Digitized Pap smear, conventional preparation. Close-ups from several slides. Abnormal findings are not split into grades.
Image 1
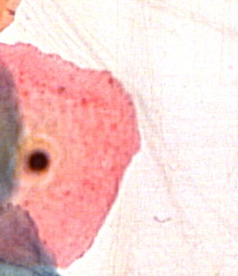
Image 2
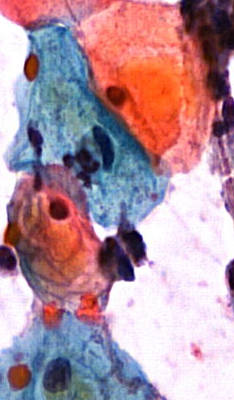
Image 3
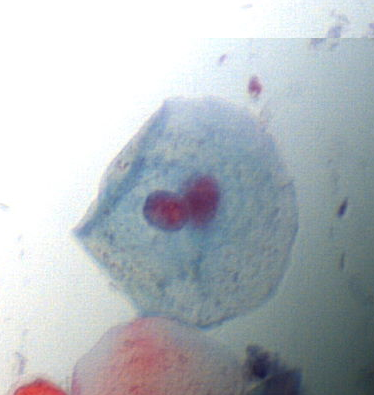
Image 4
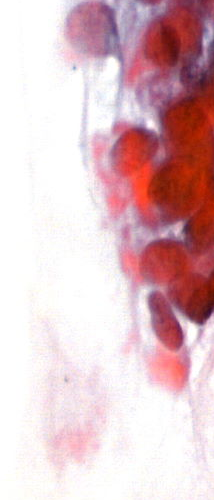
Image 1: normal cells (NILM)
Image 2: normal cells (NILM)
Image 3: normal cells (NILM)
Image 4: epithelial cell abnormality